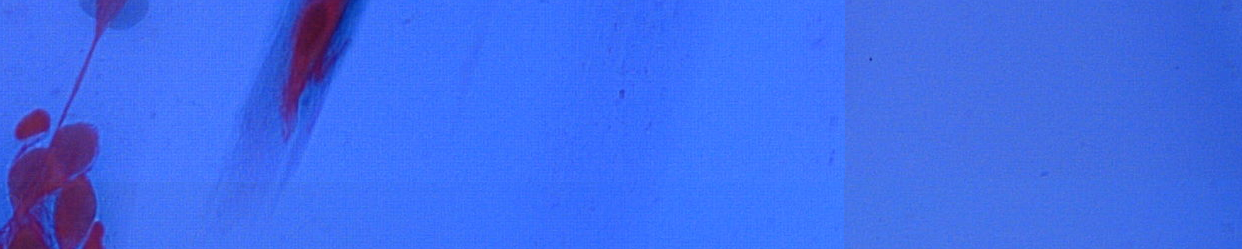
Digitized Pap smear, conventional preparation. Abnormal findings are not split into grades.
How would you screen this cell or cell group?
Not suitable for evaluation.